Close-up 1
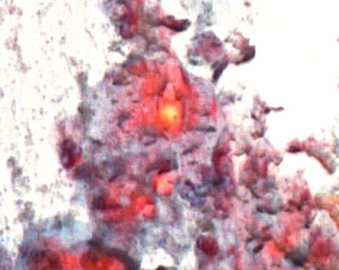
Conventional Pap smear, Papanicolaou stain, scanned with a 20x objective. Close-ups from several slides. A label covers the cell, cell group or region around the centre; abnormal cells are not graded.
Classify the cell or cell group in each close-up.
Classified as not suitable for evaluation.
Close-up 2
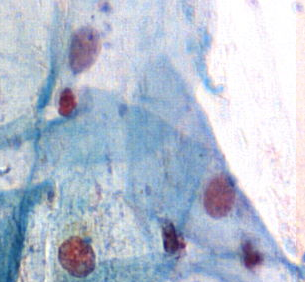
No epithelial abnormality (NILM).
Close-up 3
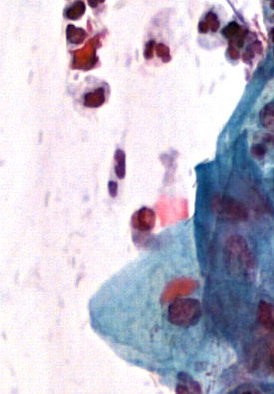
No epithelial abnormality (NILM).
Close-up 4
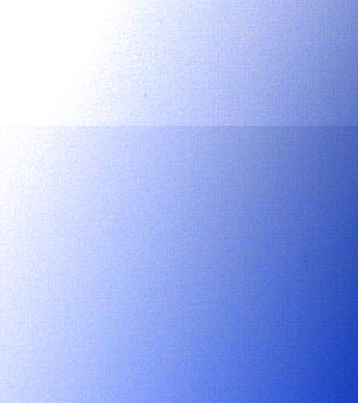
Seen here: not suitable for evaluation.
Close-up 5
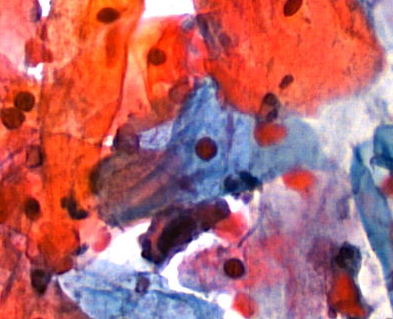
Read as no epithelial abnormality (NILM).